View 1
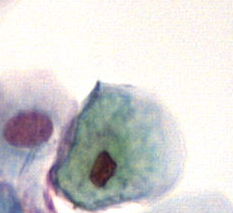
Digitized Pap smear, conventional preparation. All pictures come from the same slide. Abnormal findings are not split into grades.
Classified as normal, NILM.
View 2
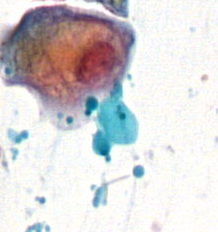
Read as normal, NILM.
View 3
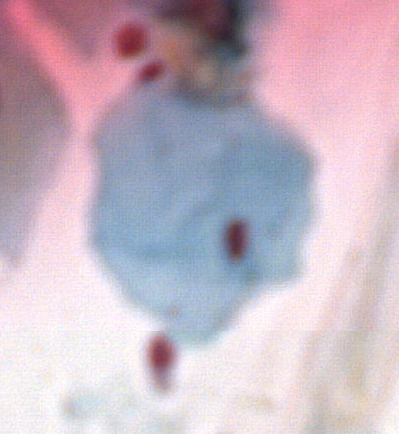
Read as not interpretable.
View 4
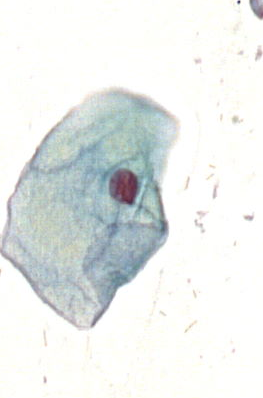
Classified as normal, NILM.
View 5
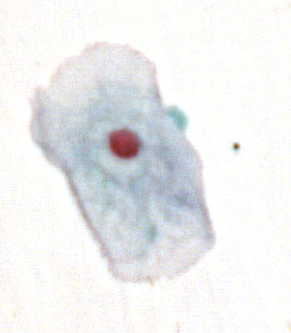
Seen here: normal, NILM.
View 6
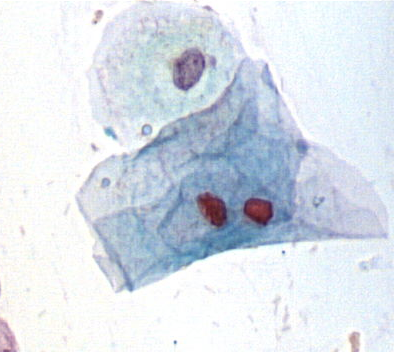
Read as normal, NILM.